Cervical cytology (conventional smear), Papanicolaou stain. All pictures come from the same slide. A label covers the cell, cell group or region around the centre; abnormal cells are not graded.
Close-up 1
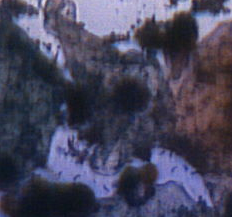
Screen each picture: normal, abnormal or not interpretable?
Unsuitable for assessment.
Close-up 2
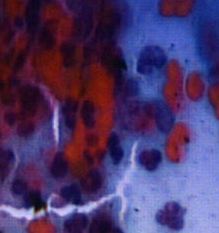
Unsuitable for assessment.
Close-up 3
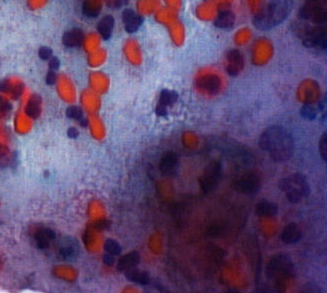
Seen here: unsuitable for assessment.